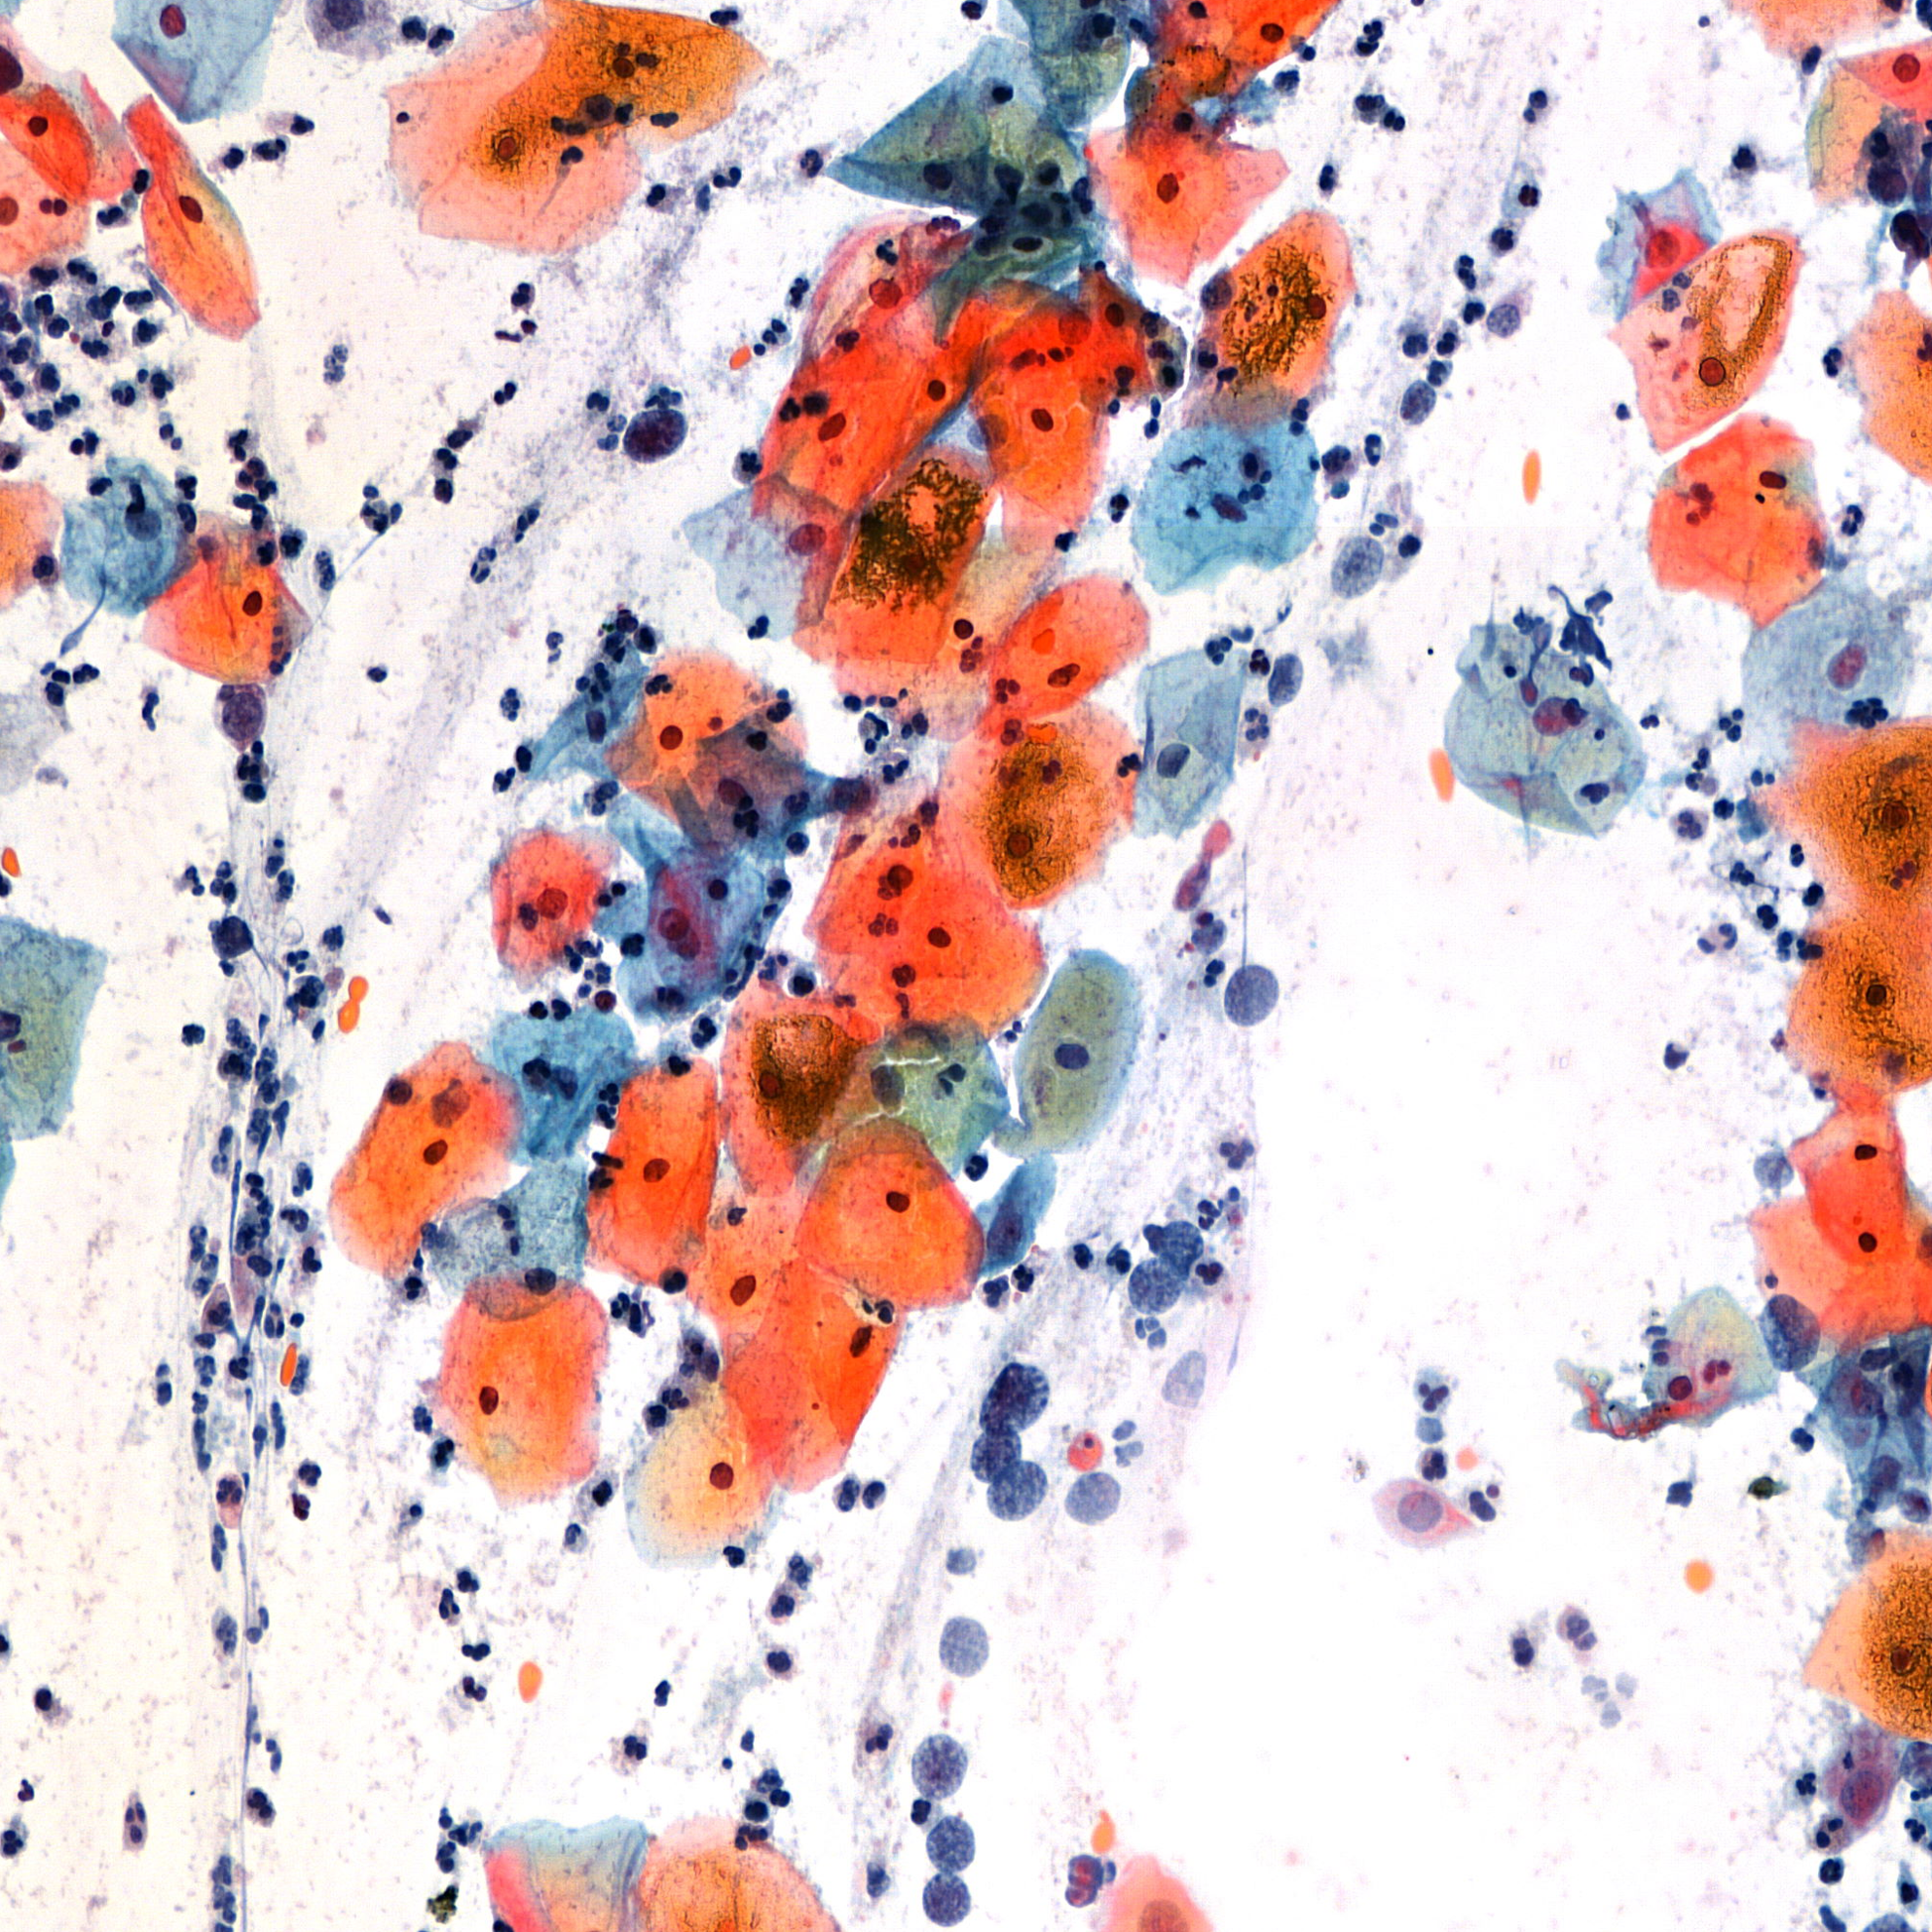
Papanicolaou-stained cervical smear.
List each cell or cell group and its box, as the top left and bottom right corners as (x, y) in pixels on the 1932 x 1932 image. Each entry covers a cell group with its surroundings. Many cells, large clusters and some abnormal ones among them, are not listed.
1. Not suitable for evaluation: (0, 824), (193, 1284)